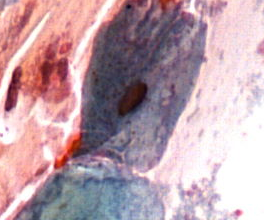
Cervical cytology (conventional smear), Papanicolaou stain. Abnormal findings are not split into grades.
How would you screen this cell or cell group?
Not interpretable.